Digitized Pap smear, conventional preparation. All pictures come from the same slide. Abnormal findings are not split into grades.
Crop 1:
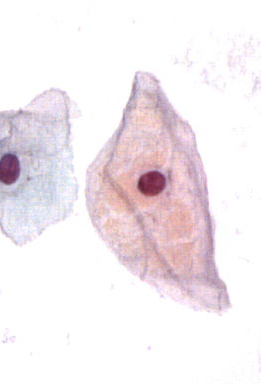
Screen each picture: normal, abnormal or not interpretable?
Classified as no epithelial abnormality (NILM).
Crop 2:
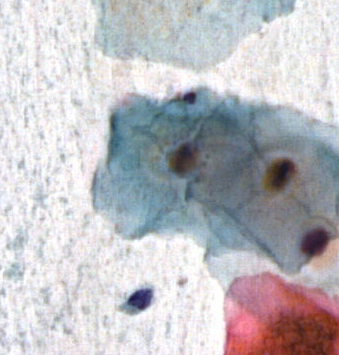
Read as not suitable for evaluation.
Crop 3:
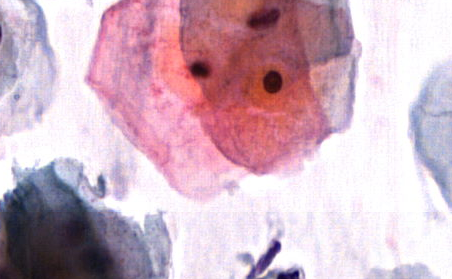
Read as no epithelial abnormality (NILM).
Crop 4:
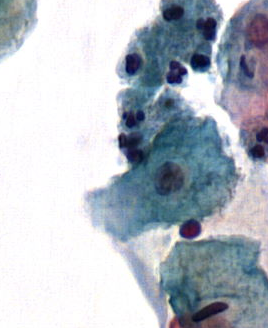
Interpretation: no epithelial abnormality (NILM).
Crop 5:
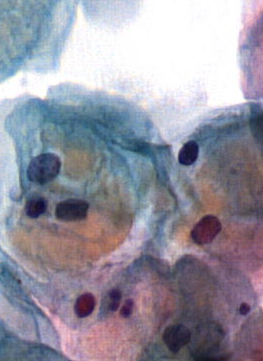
Seen here: no epithelial abnormality (NILM).
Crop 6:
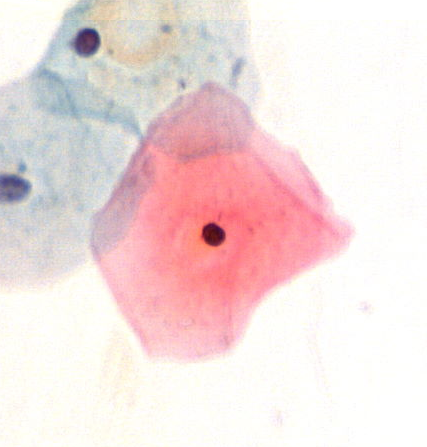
Read as no epithelial abnormality (NILM).
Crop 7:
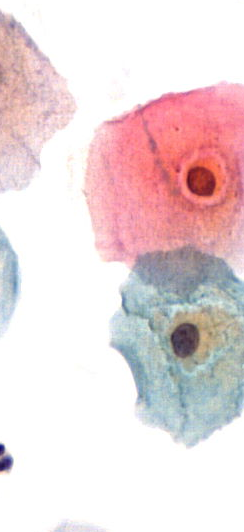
Read as no epithelial abnormality (NILM).
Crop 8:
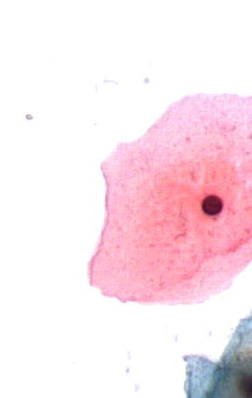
Classified as no epithelial abnormality (NILM).